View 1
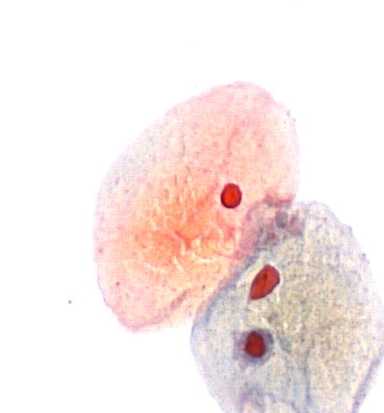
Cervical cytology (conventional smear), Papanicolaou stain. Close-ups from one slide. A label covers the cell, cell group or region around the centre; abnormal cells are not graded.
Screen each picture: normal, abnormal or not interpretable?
No epithelial abnormality (NILM).
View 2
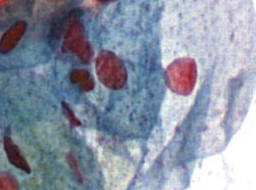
Read as no epithelial abnormality (NILM).
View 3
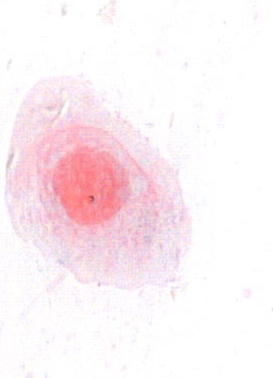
Classified as abnormal cells (epithelial cell abnormality).
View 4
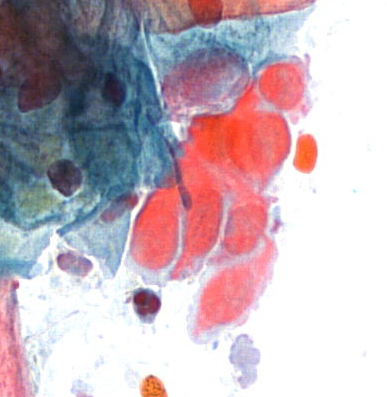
Classified as abnormal cells (epithelial cell abnormality).
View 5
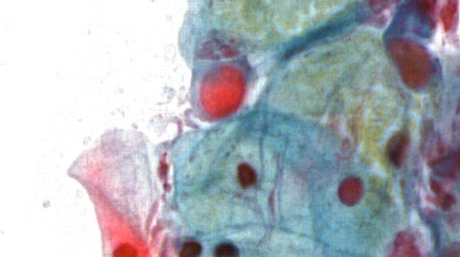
Seen here: abnormal cells (epithelial cell abnormality).